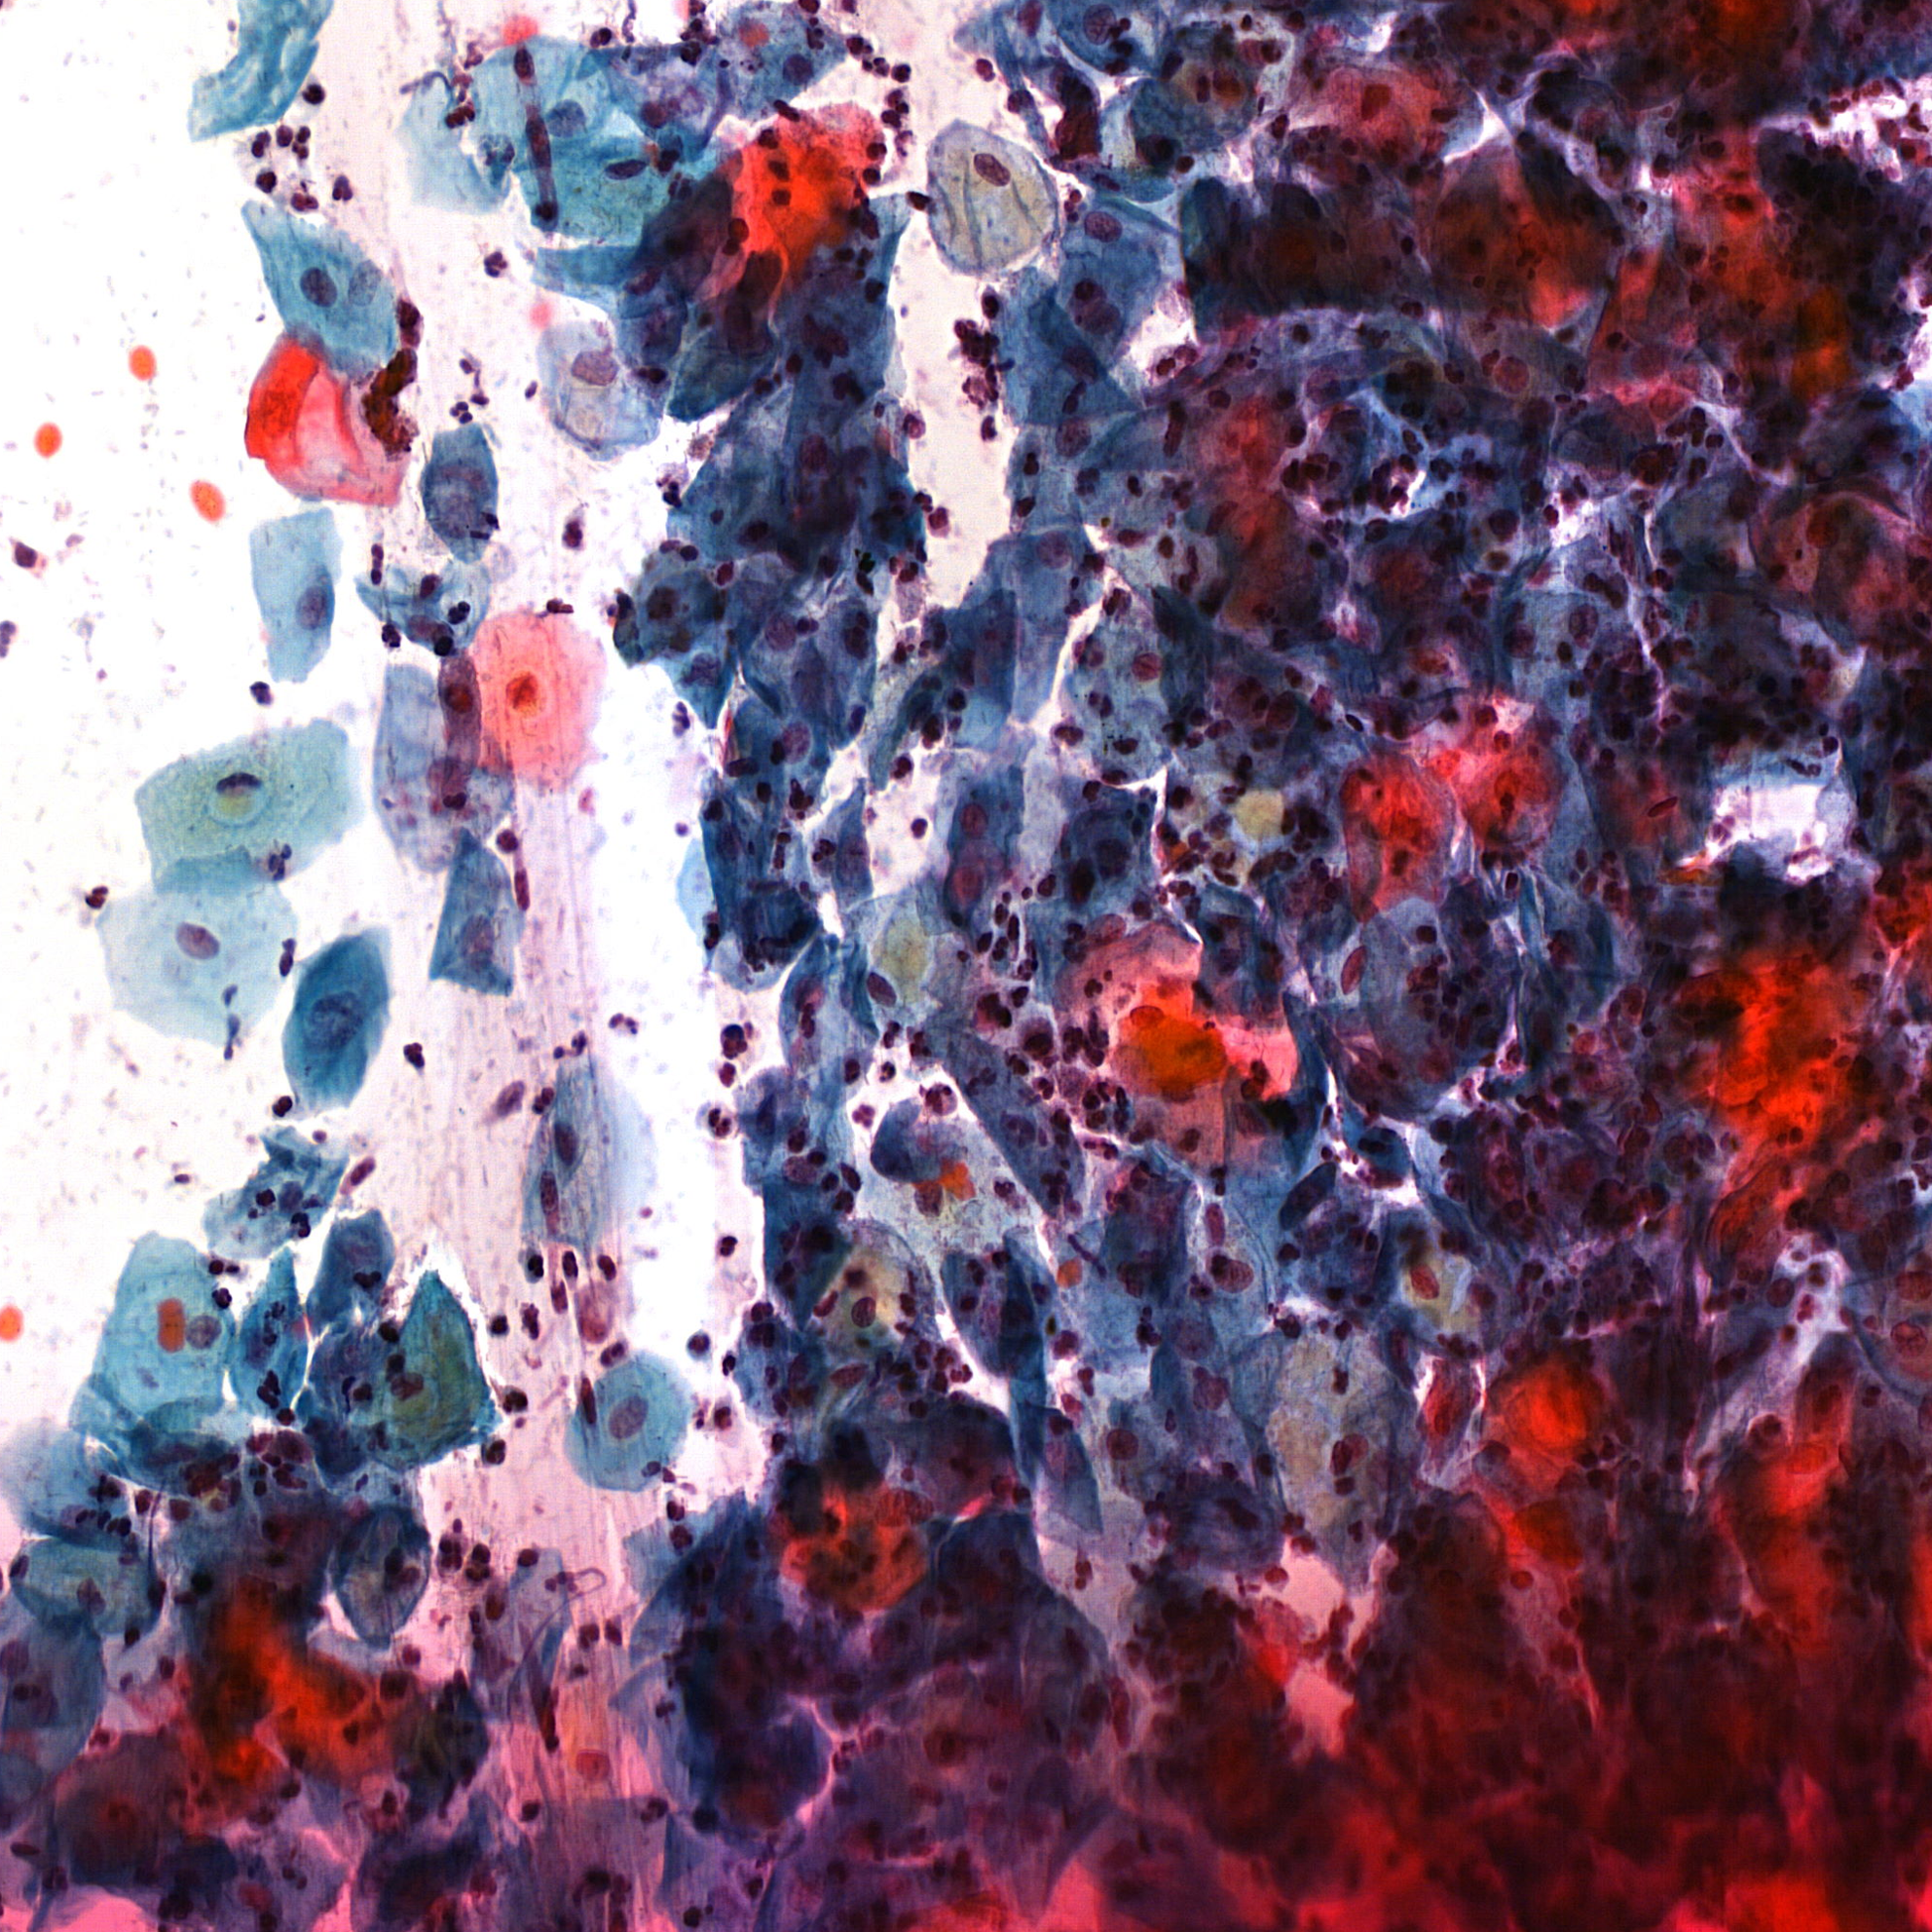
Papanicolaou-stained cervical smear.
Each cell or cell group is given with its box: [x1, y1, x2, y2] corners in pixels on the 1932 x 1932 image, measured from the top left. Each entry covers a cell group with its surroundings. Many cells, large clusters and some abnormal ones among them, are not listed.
Abnormal epithelial cells: [193, 845, 485, 1196]
Negative for intraepithelial lesion or malignancy (NILM): [839, 36, 1149, 359]; [0, 1150, 348, 1549]; [0, 1354, 147, 1582]